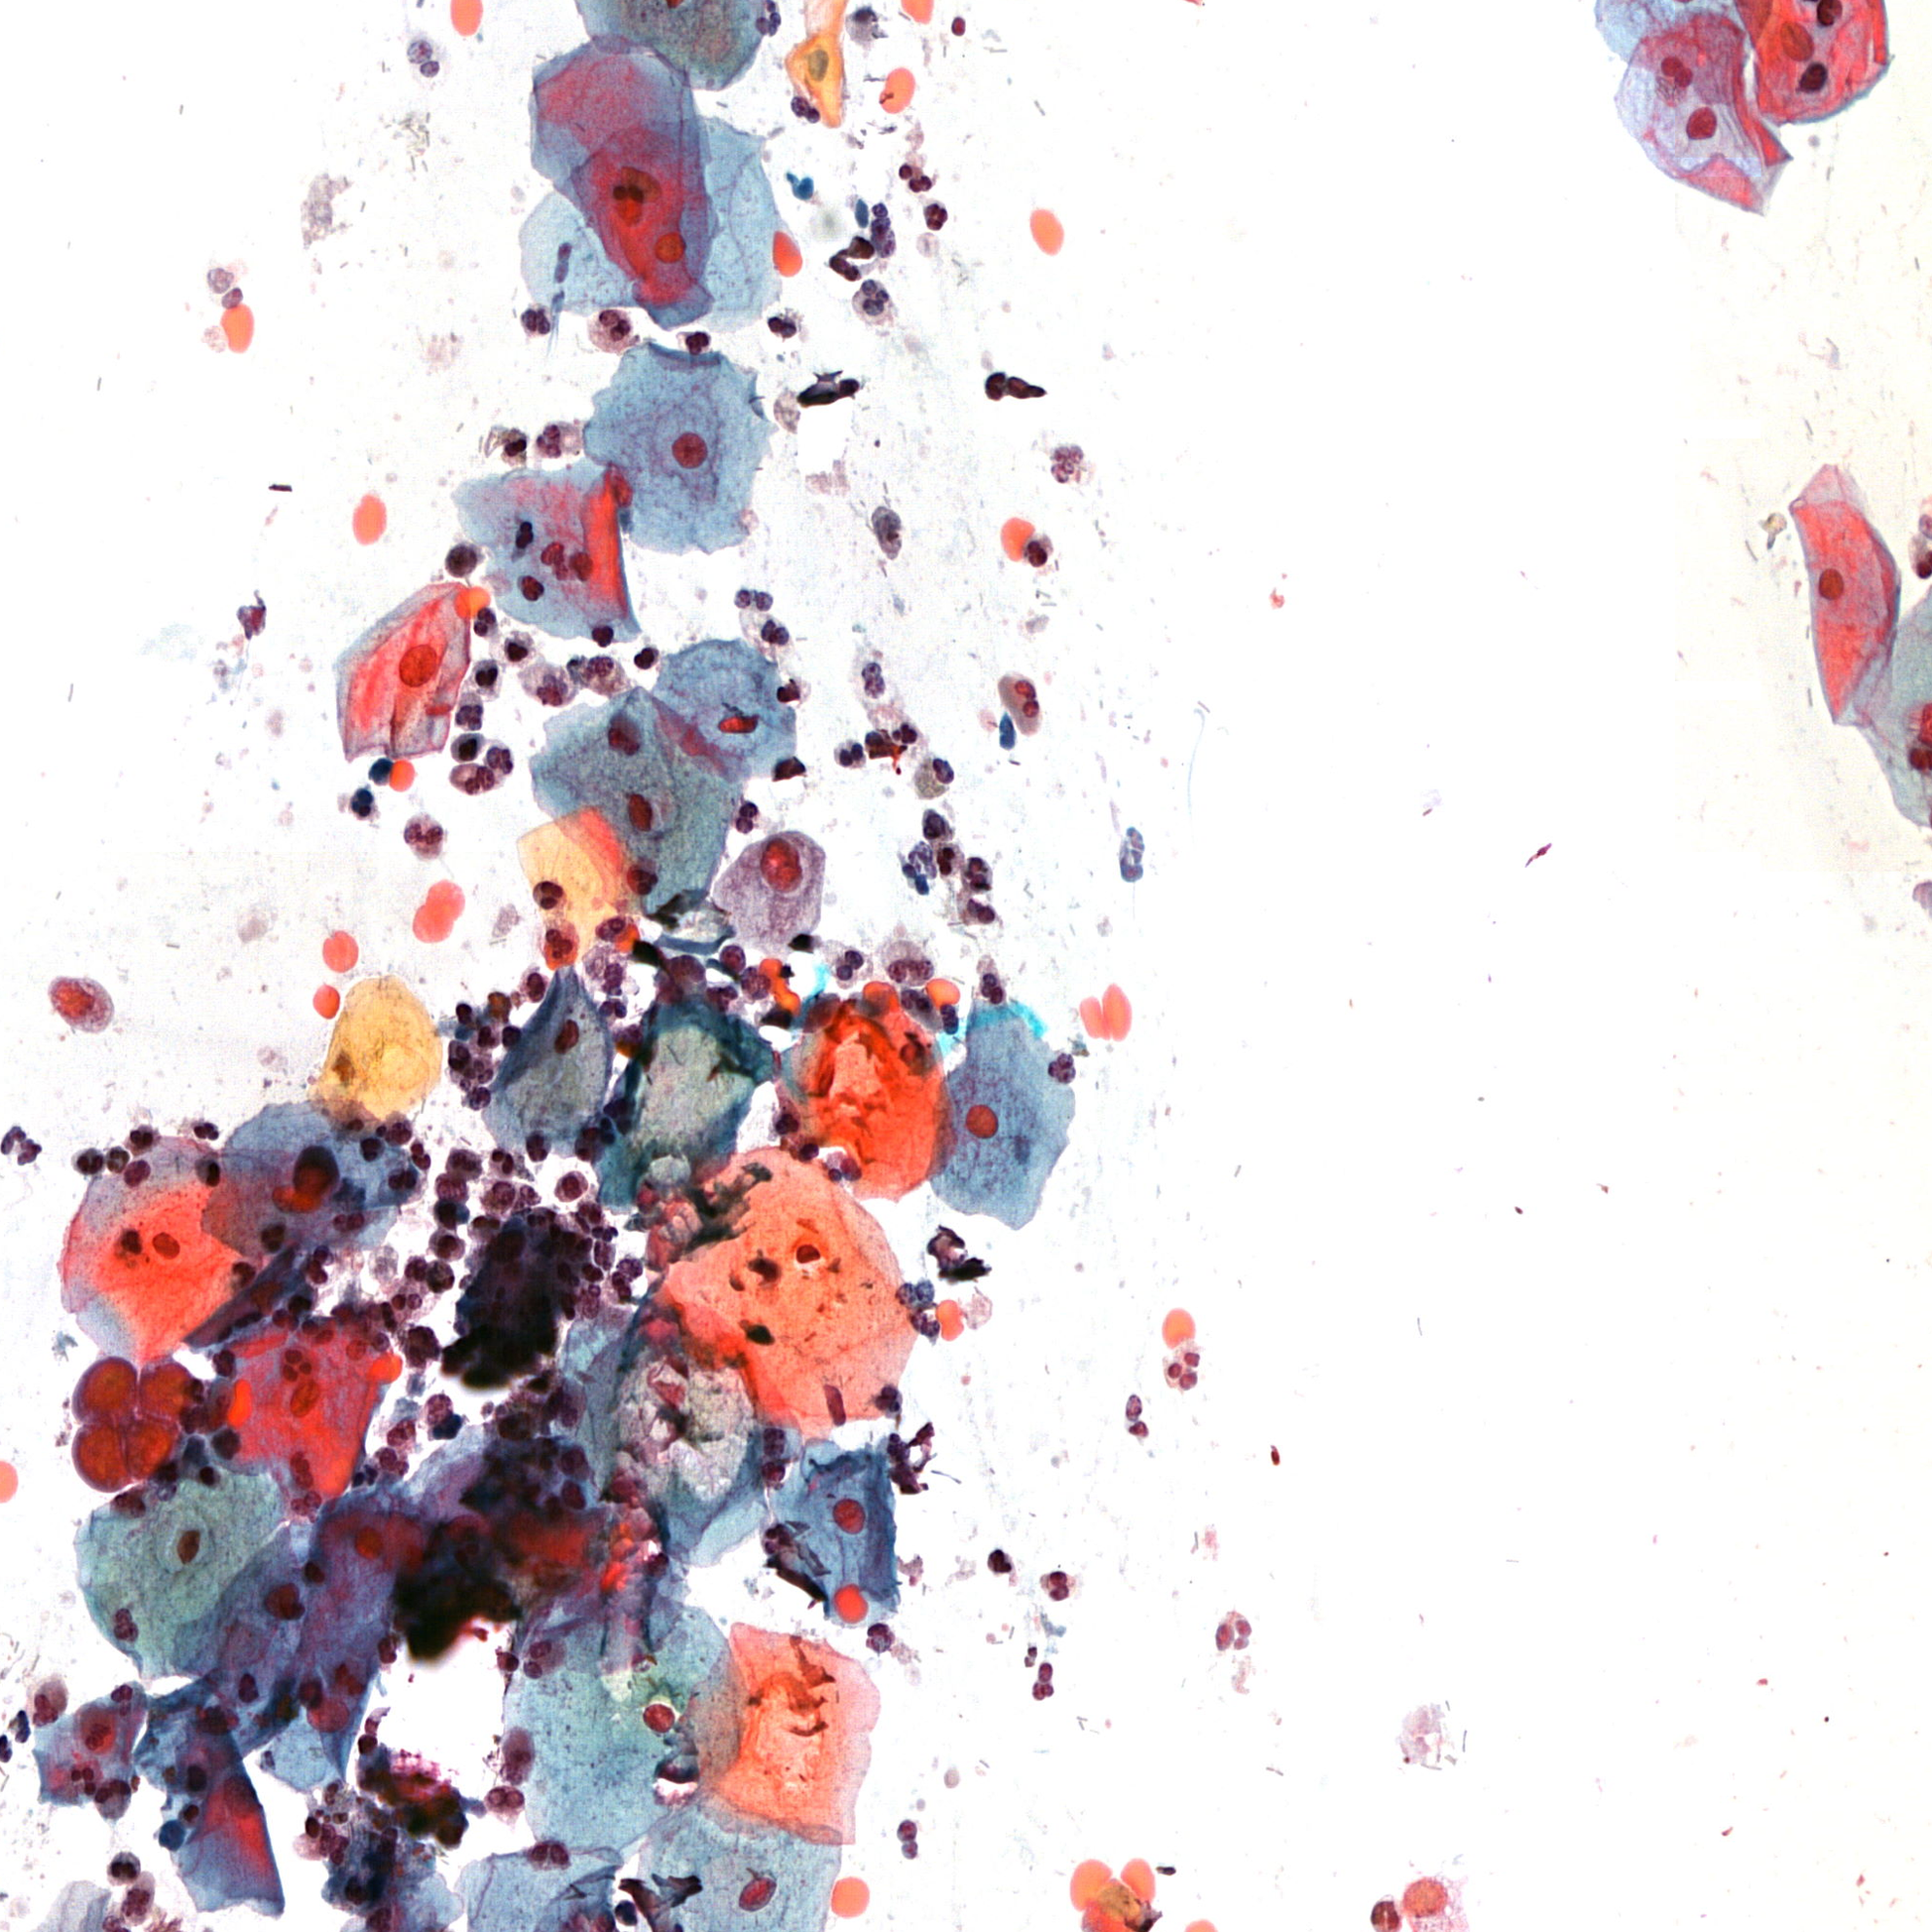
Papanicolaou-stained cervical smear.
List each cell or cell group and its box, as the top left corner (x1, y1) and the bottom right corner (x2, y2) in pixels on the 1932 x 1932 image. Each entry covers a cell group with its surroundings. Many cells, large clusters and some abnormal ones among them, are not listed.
1. No epithelial abnormality (NILM): x1=1509, y1=0, x2=1932, y2=294
2. No epithelial abnormality (NILM): x1=449, y1=551, x2=887, y2=1002
3. No epithelial abnormality (NILM): x1=674, y1=1361, x2=995, y2=1699